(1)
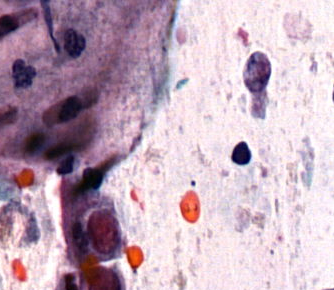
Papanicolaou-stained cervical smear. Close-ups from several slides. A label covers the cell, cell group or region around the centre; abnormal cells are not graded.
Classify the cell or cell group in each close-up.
Classified as negative for intraepithelial lesion or malignancy (NILM).
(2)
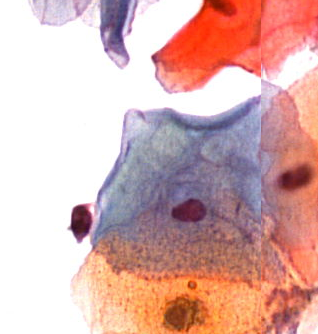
Classified as negative for intraepithelial lesion or malignancy (NILM).
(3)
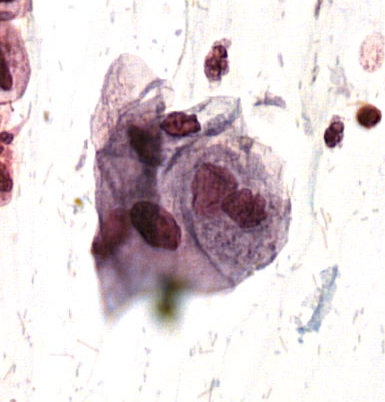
Read as abnormal epithelial cells.
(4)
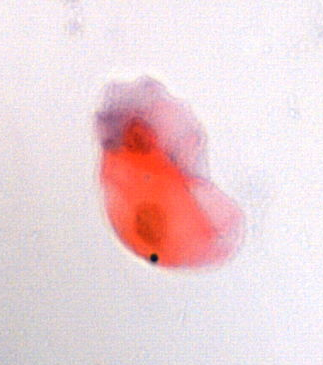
Interpretation: negative for intraepithelial lesion or malignancy (NILM).
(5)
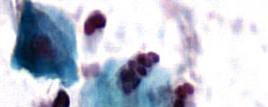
Interpretation: not suitable for evaluation.
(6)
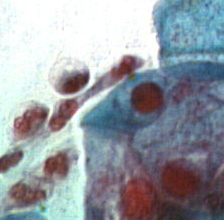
Interpretation: negative for intraepithelial lesion or malignancy (NILM).
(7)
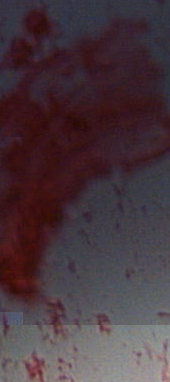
Read as not suitable for evaluation.
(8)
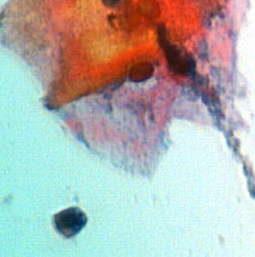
Read as negative for intraepithelial lesion or malignancy (NILM).